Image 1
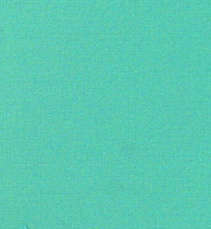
Digitized Pap smear, conventional preparation.
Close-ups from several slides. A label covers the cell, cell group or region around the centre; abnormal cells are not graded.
Classified as not interpretable.
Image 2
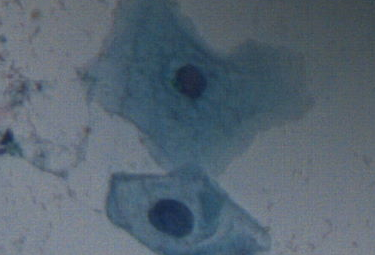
Seen here: epithelial cell abnormality.
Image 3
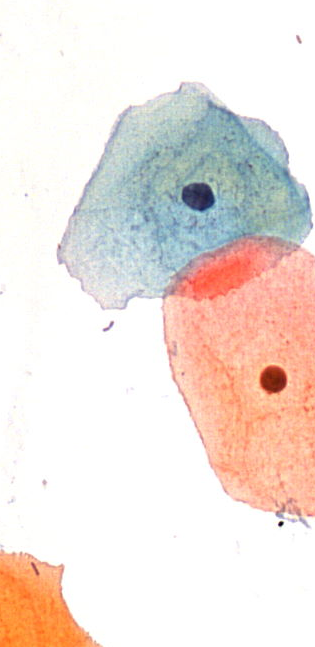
Normal, NILM.
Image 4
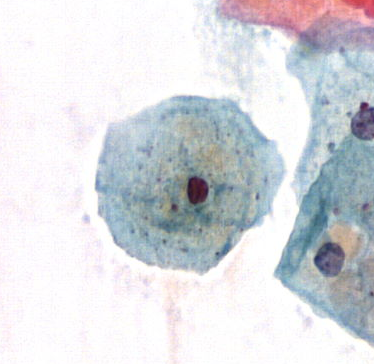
Interpretation: normal, NILM.
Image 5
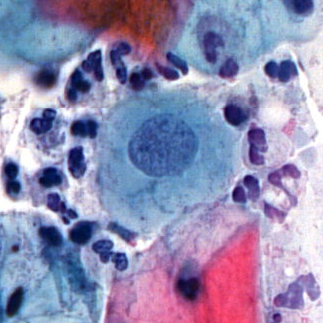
Read as epithelial cell abnormality.
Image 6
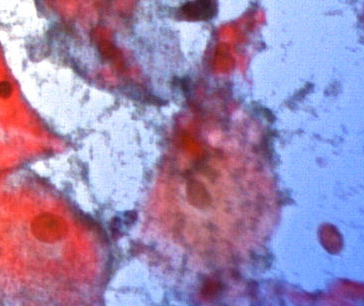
Classified as normal, NILM.